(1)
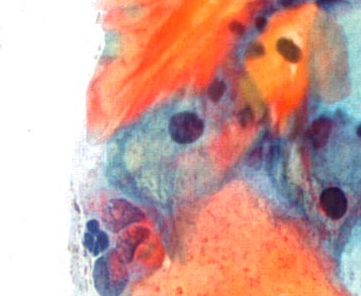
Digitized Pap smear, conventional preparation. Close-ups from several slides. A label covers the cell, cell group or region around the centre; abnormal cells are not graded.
Screening result: negative for intraepithelial lesion or malignancy (NILM)
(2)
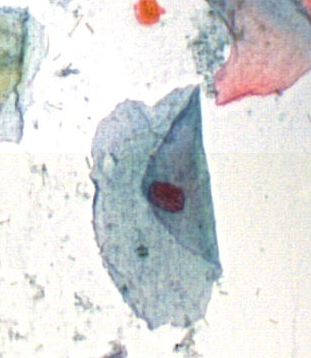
Screening result: negative for intraepithelial lesion or malignancy (NILM)
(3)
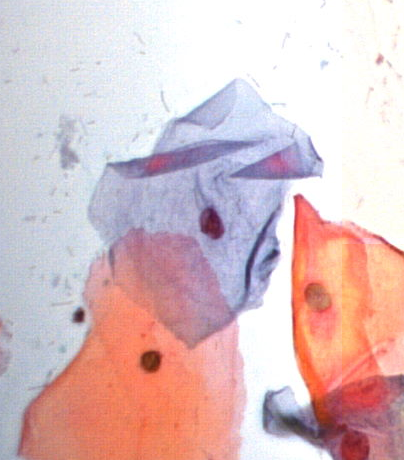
Screening result: negative for intraepithelial lesion or malignancy (NILM)
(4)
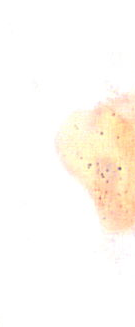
Screening result: not interpretable
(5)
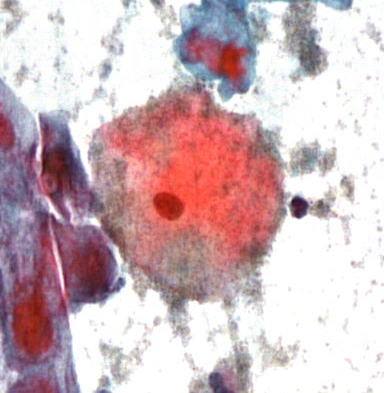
Screening result: negative for intraepithelial lesion or malignancy (NILM)